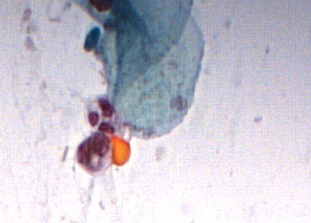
Conventional Pap smear, Papanicolaou stain, scanned with a 20x objective.
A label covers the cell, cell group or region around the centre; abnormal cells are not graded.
Interpretation: unsuitable for assessment.